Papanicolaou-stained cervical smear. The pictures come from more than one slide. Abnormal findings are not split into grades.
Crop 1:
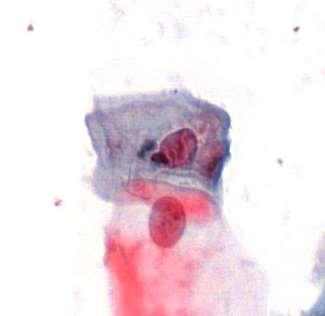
Classified as normal cells (NILM).
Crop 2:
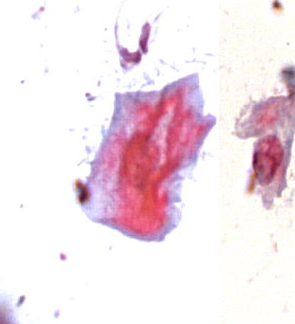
Classified as abnormal cells (epithelial cell abnormality).
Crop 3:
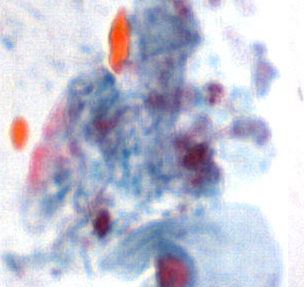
Not interpretable.
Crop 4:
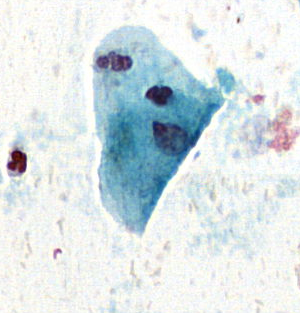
Interpretation: normal cells (NILM).
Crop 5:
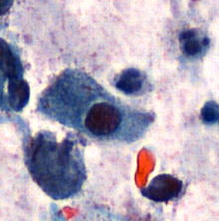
Normal cells (NILM).
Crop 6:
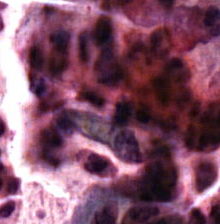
Not interpretable.
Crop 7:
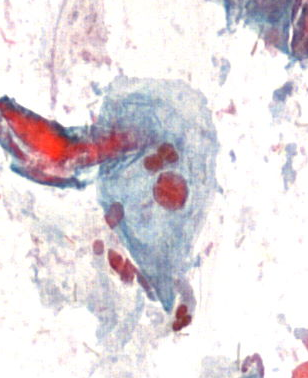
Read as normal cells (NILM).
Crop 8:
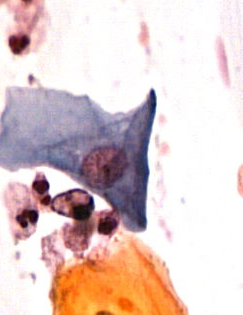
Read as abnormal cells (epithelial cell abnormality).